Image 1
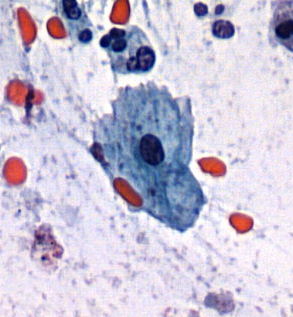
Digitized Pap smear, conventional preparation.
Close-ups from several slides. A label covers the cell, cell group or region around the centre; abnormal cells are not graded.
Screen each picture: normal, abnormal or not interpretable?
Read as negative for intraepithelial lesion or malignancy (NILM).
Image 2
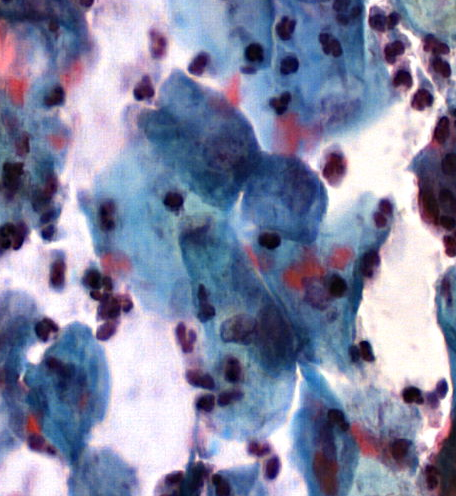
Negative for intraepithelial lesion or malignancy (NILM).
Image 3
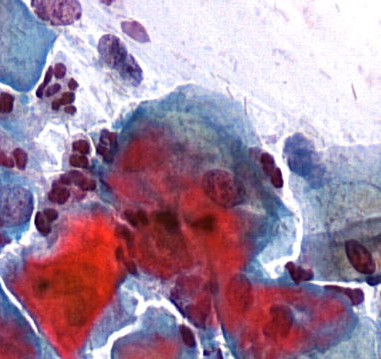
Seen here: negative for intraepithelial lesion or malignancy (NILM).
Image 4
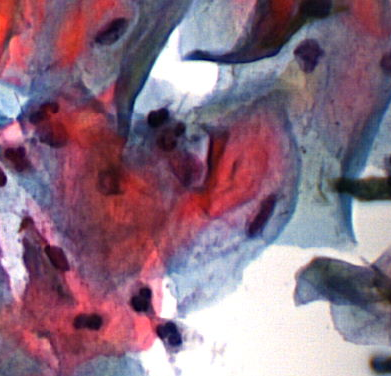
Interpretation: negative for intraepithelial lesion or malignancy (NILM).
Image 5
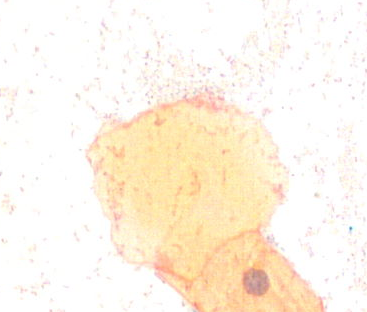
Not interpretable.